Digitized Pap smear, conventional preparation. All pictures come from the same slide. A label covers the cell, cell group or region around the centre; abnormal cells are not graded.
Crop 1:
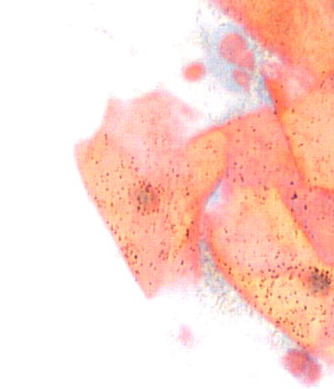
Read as not suitable for evaluation.
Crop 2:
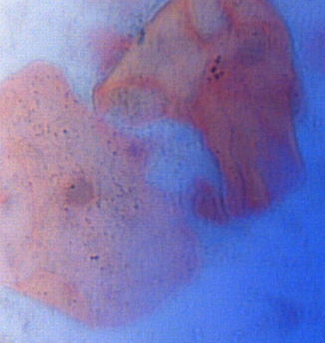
Classified as not suitable for evaluation.
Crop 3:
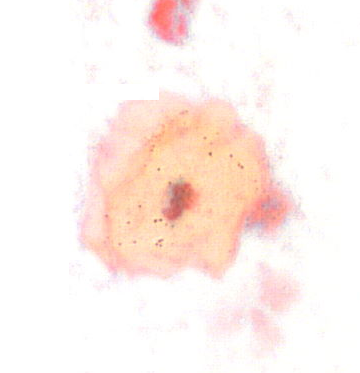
Classified as not suitable for evaluation.
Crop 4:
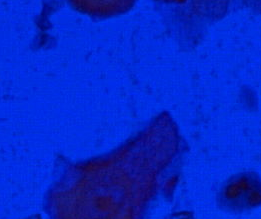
Seen here: not suitable for evaluation.
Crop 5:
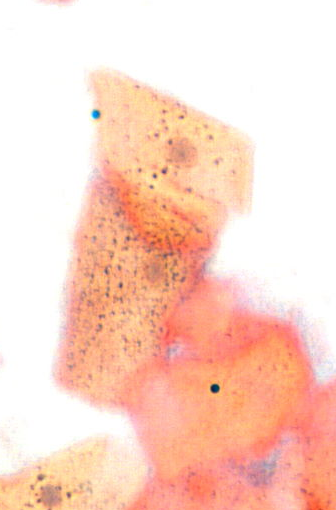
Read as not suitable for evaluation.
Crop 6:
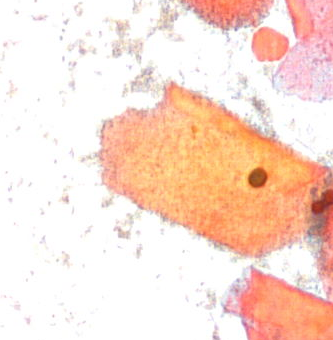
Classified as not suitable for evaluation.
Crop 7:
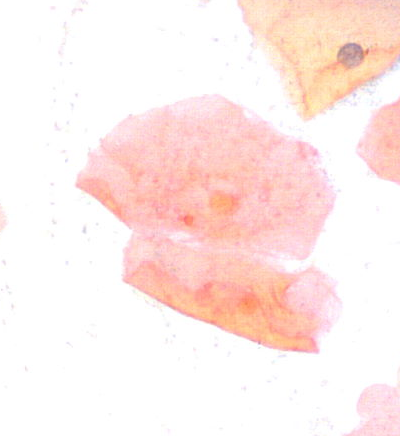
Classified as not suitable for evaluation.
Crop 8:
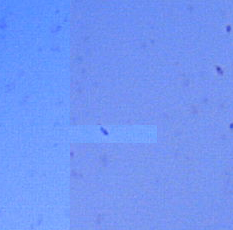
Seen here: not suitable for evaluation.